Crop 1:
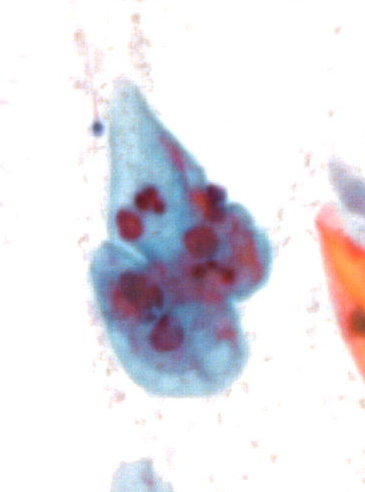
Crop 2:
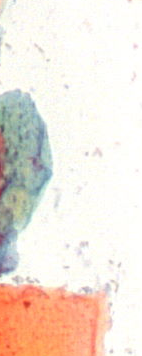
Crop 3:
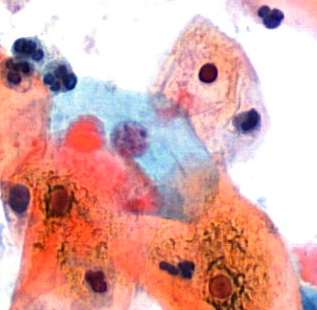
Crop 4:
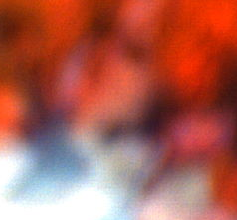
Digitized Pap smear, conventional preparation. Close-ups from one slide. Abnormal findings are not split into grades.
Crop 1: not interpretable
Crop 2: not interpretable
Crop 3: normal cells (NILM)
Crop 4: not interpretable